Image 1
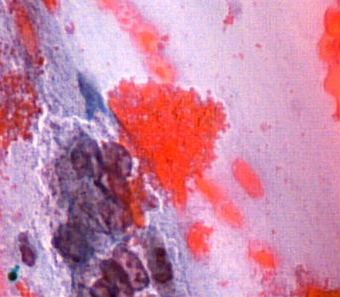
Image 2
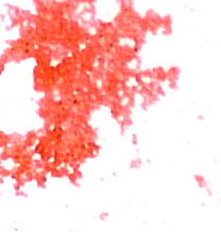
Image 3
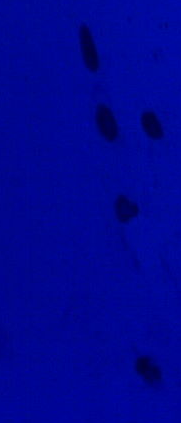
Digitized Pap smear, conventional preparation.
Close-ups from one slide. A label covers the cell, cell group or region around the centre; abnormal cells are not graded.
Image 1: not interpretable
Image 2: not interpretable
Image 3: not interpretable